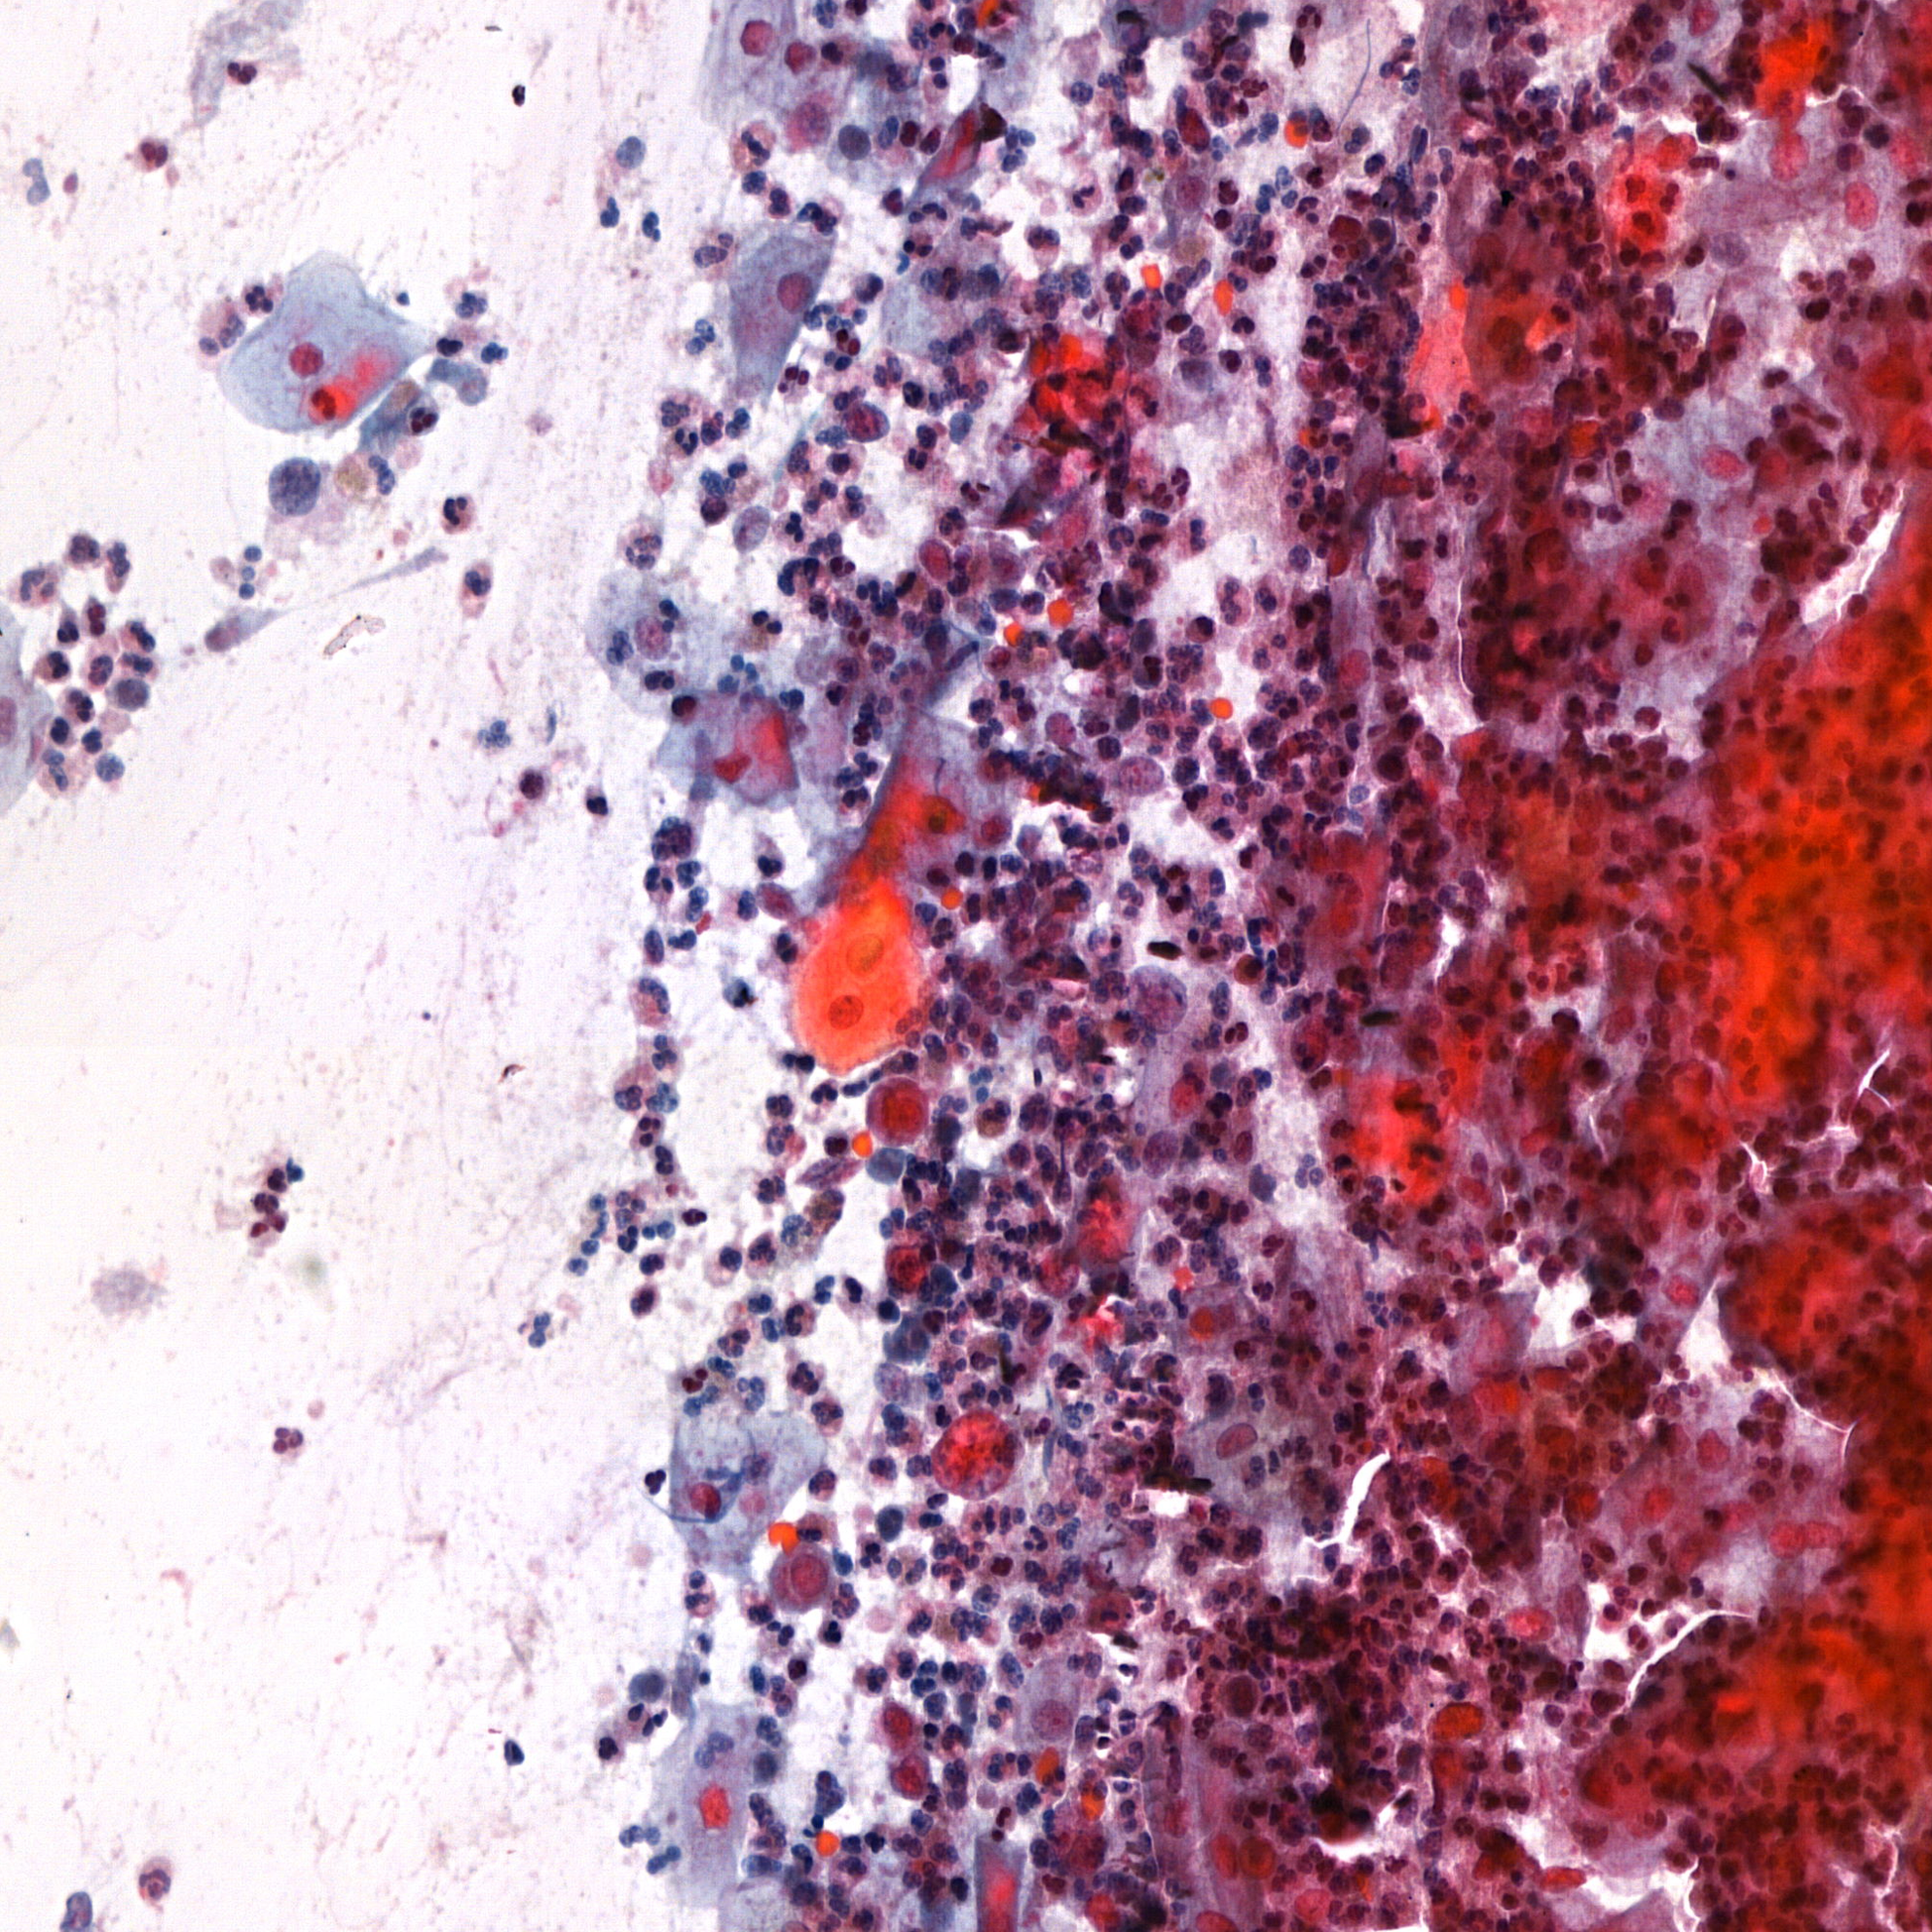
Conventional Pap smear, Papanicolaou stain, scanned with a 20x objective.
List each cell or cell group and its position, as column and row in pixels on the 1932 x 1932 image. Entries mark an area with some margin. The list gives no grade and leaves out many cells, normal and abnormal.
Normal, NILM: column 1791, row 100; column 777, row 281; column 307, row 349
Unsuitable for assessment: column 817, row 134; column 1089, row 384; column 1514, row 1443